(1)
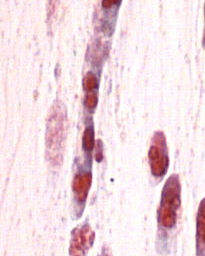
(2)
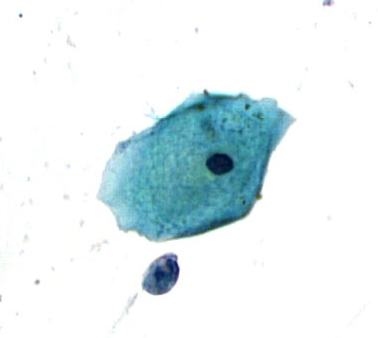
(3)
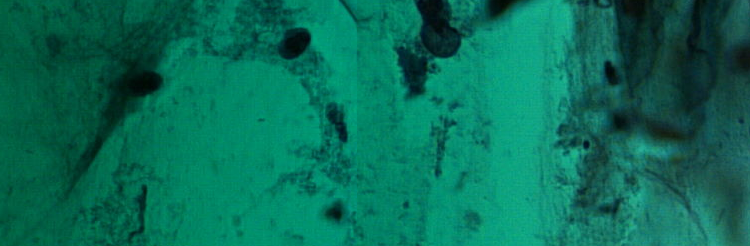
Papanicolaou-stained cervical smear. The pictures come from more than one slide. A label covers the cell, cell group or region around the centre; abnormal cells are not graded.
{"image_1": "not interpretable", "image_2": "normal cells (NILM)", "image_3": "not interpretable"}